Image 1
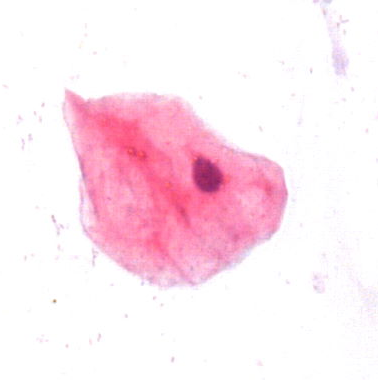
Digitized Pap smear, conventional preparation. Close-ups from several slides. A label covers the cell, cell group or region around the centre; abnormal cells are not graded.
{"screening_result": "normal cells (NILM)"}
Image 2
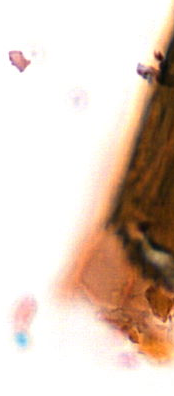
{"screening_result": "not interpretable"}
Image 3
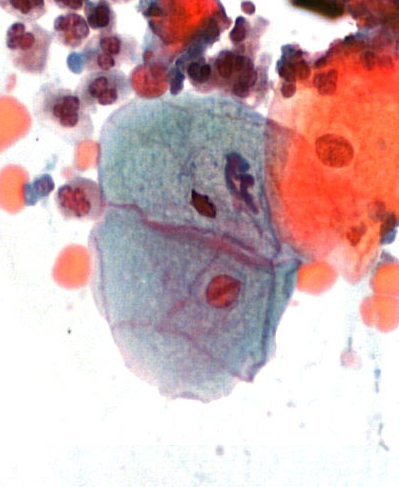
{"screening_result": "normal cells (NILM)"}
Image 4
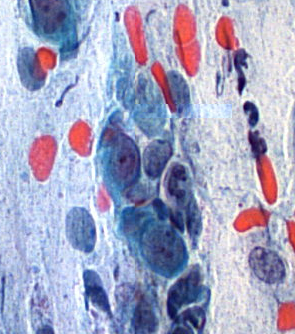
{"screening_result": "normal cells (NILM)"}
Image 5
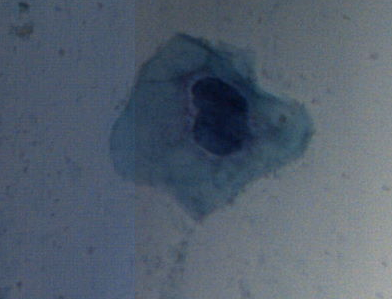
{"screening_result": "abnormal cells (epithelial cell abnormality)"}
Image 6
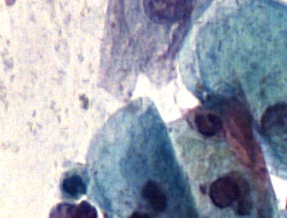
{"screening_result": "abnormal cells (epithelial cell abnormality)"}